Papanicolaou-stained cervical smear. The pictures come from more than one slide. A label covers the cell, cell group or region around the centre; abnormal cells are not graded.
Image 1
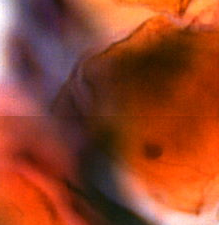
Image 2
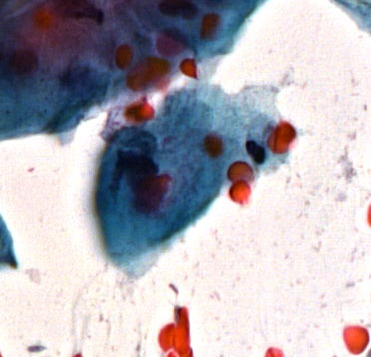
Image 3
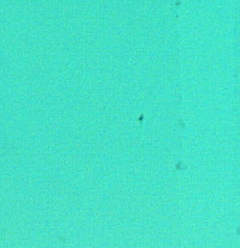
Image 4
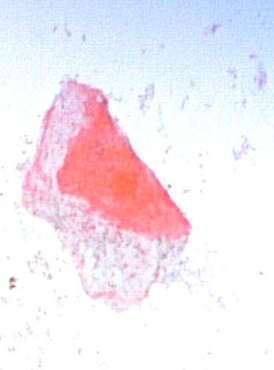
Image 1: not interpretable
Image 2: abnormal epithelial cells
Image 3: not interpretable
Image 4: not interpretable